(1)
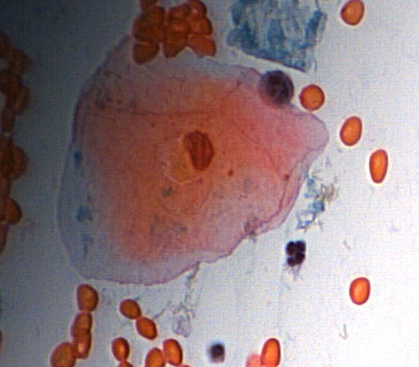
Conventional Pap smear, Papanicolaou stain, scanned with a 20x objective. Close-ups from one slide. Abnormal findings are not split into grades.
Read as negative for intraepithelial lesion or malignancy (NILM).
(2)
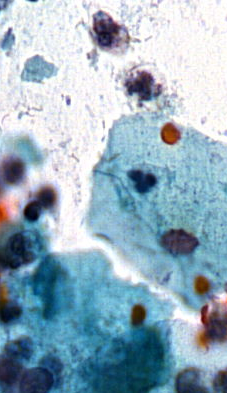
Negative for intraepithelial lesion or malignancy (NILM).
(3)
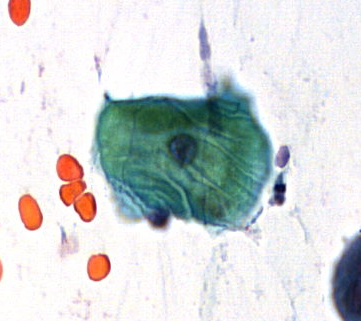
Seen here: negative for intraepithelial lesion or malignancy (NILM).
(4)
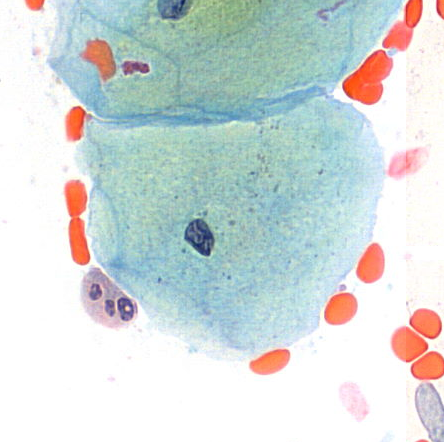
Read as negative for intraepithelial lesion or malignancy (NILM).
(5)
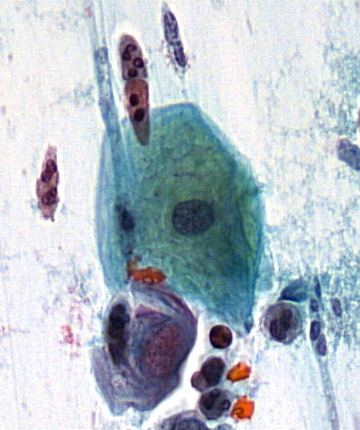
Seen here: negative for intraepithelial lesion or malignancy (NILM).